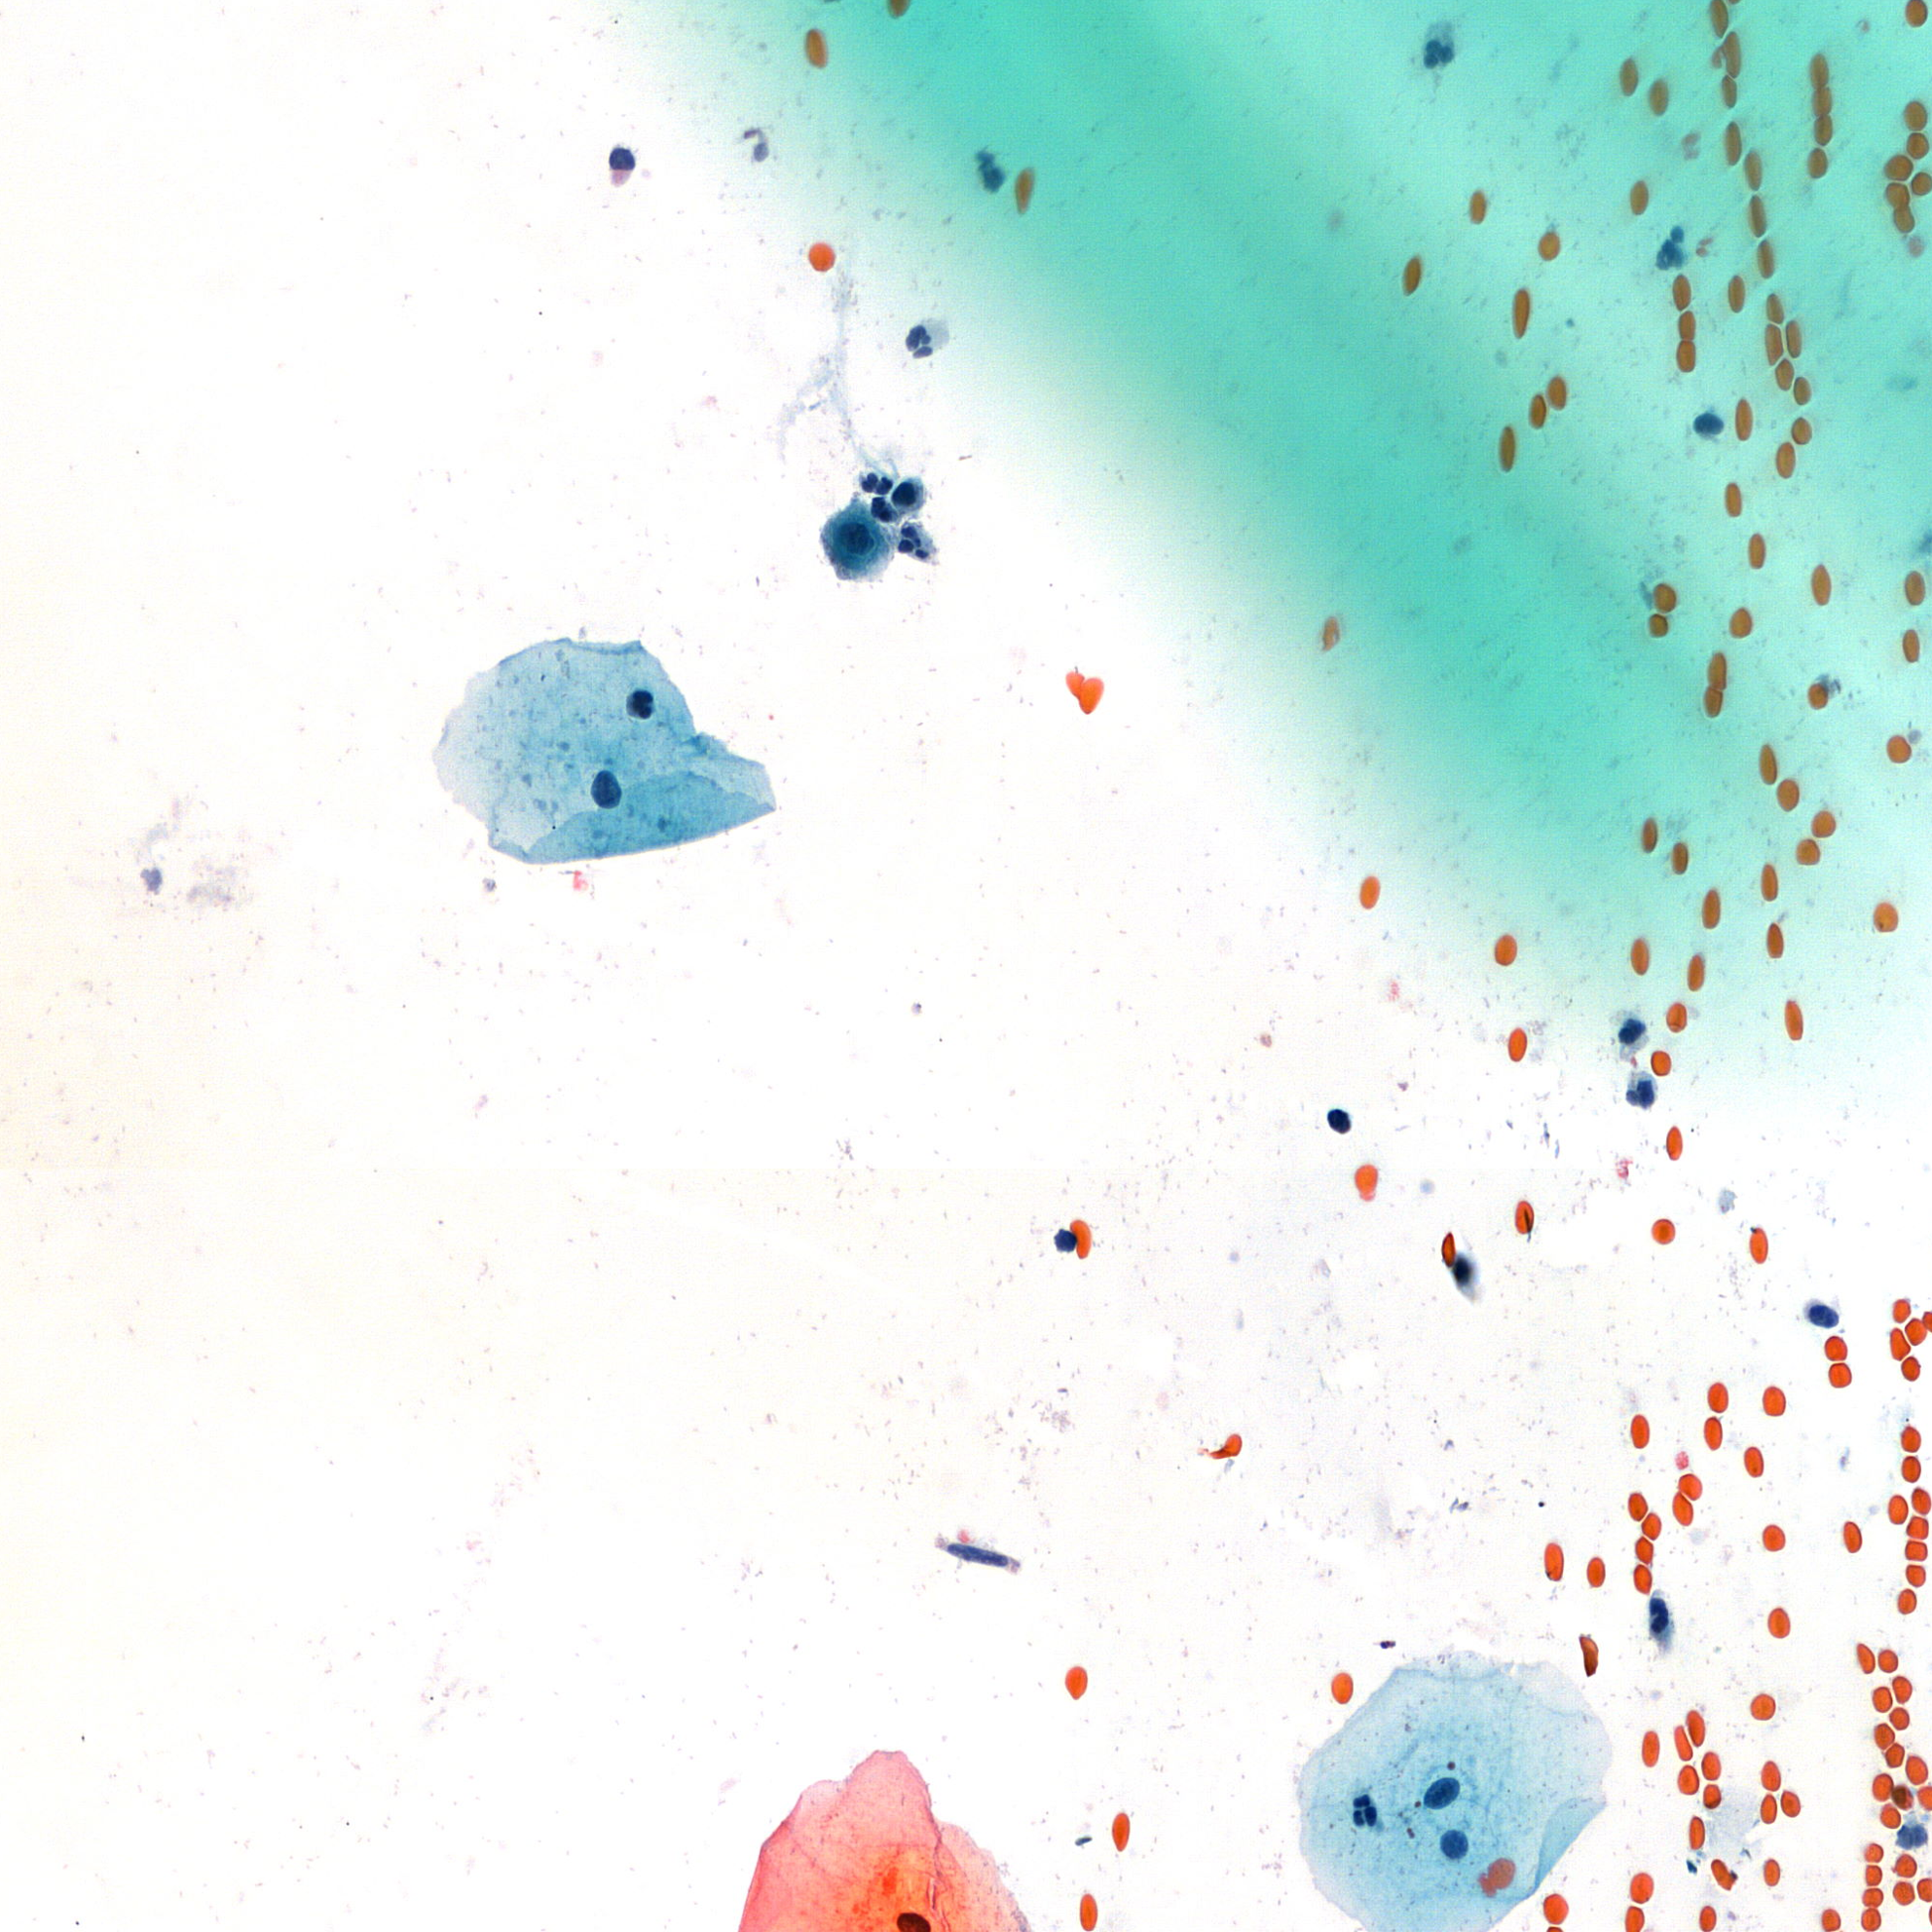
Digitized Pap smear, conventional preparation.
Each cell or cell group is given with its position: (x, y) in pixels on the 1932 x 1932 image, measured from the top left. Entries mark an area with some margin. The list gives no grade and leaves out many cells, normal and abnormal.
No epithelial abnormality (NILM) at (608, 753)
No epithelial abnormality (NILM) at (1452, 1747)
No epithelial abnormality (NILM) at (865, 1824)